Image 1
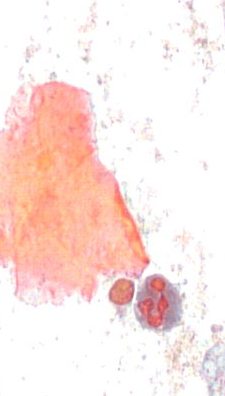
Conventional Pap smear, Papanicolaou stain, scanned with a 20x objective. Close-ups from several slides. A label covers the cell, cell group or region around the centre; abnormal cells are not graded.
{"screening_result": "not interpretable"}
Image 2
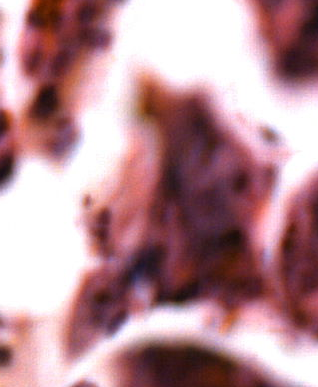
{"screening_result": "not interpretable"}
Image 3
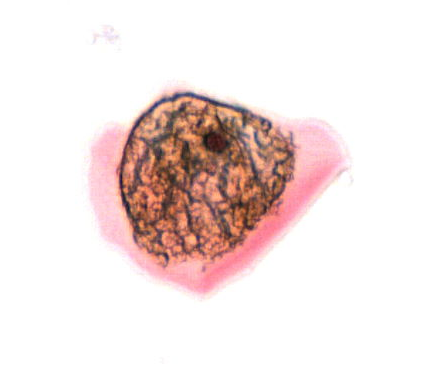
{"screening_result": "not interpretable"}